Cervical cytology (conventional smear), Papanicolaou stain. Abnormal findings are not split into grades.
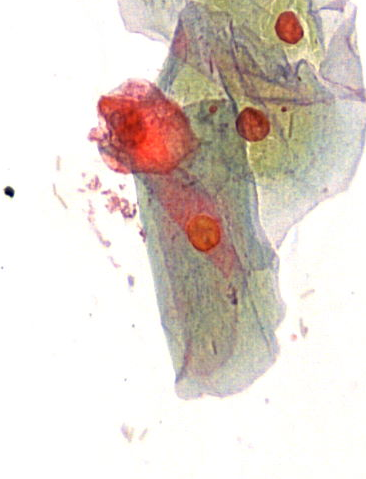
Seen here: normal, NILM.